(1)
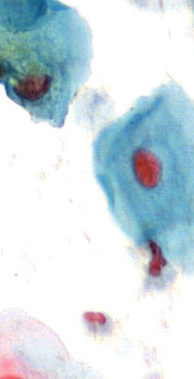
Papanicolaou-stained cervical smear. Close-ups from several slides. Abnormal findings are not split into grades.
Screening result: negative for intraepithelial lesion or malignancy (NILM)
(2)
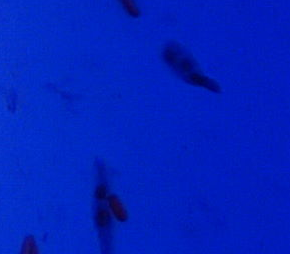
Screening result: not interpretable
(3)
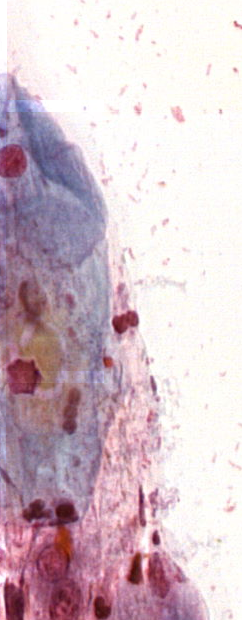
Screening result: negative for intraepithelial lesion or malignancy (NILM)
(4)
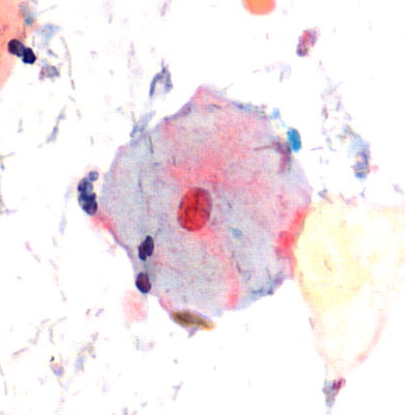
Screening result: negative for intraepithelial lesion or malignancy (NILM)
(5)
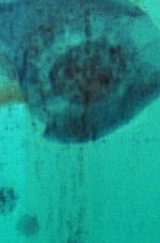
Screening result: abnormal epithelial cells
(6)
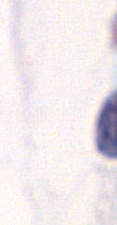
Screening result: not interpretable
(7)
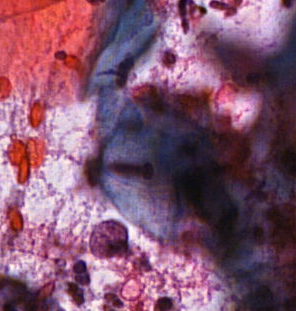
Screening result: not interpretable
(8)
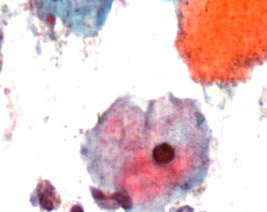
Screening result: negative for intraepithelial lesion or malignancy (NILM)